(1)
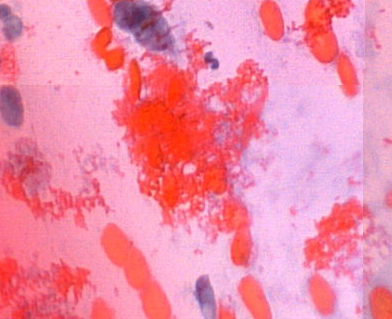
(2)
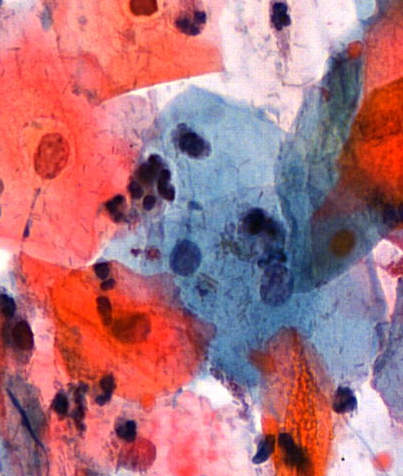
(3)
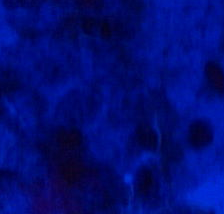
Cervical cytology (conventional smear), Papanicolaou stain.
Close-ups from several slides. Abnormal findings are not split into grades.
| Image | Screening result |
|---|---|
| 1 | not interpretable |
| 2 | normal, NILM |
| 3 | not interpretable |